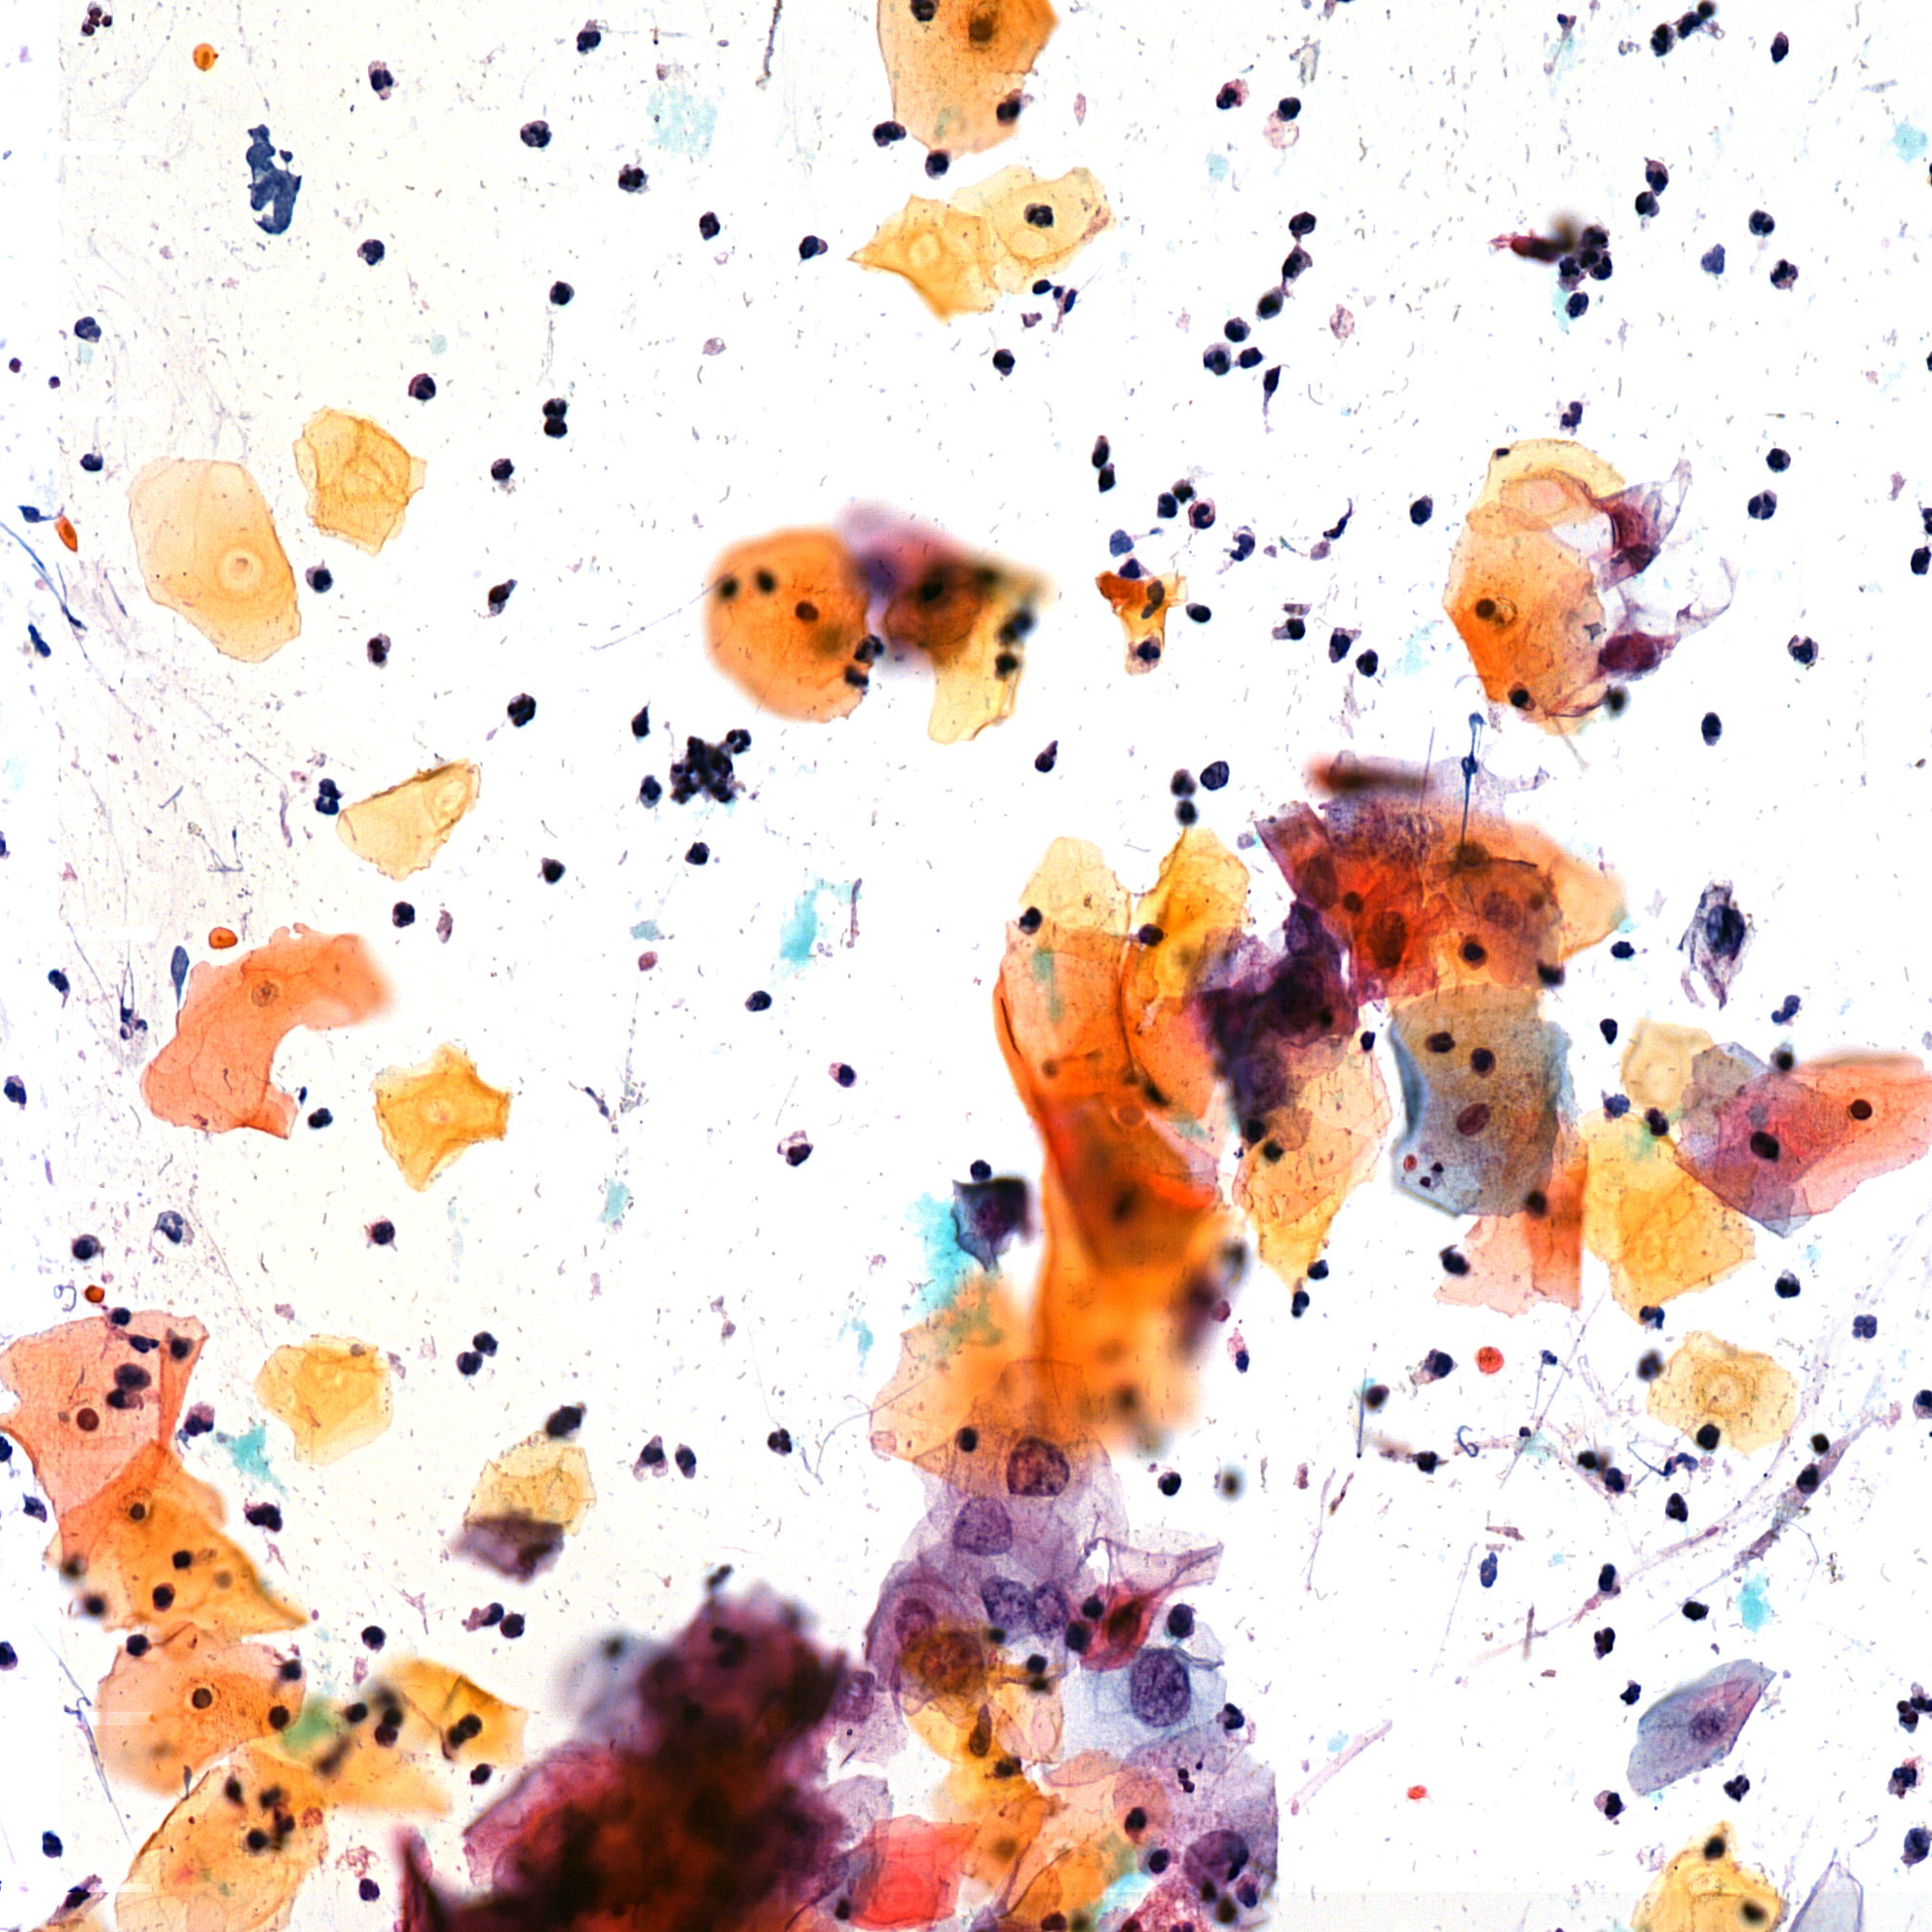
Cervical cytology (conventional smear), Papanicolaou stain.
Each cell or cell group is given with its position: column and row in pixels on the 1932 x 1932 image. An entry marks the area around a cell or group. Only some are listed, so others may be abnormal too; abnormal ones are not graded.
Abnormal cells (epithelial cell abnormality) at column 1267, row 1026
Normal cells (NILM) at column 1753, row 1138
Abnormal cells (epithelial cell abnormality) at column 976, row 1567
Normal cells (NILM) at column 1697, row 1728